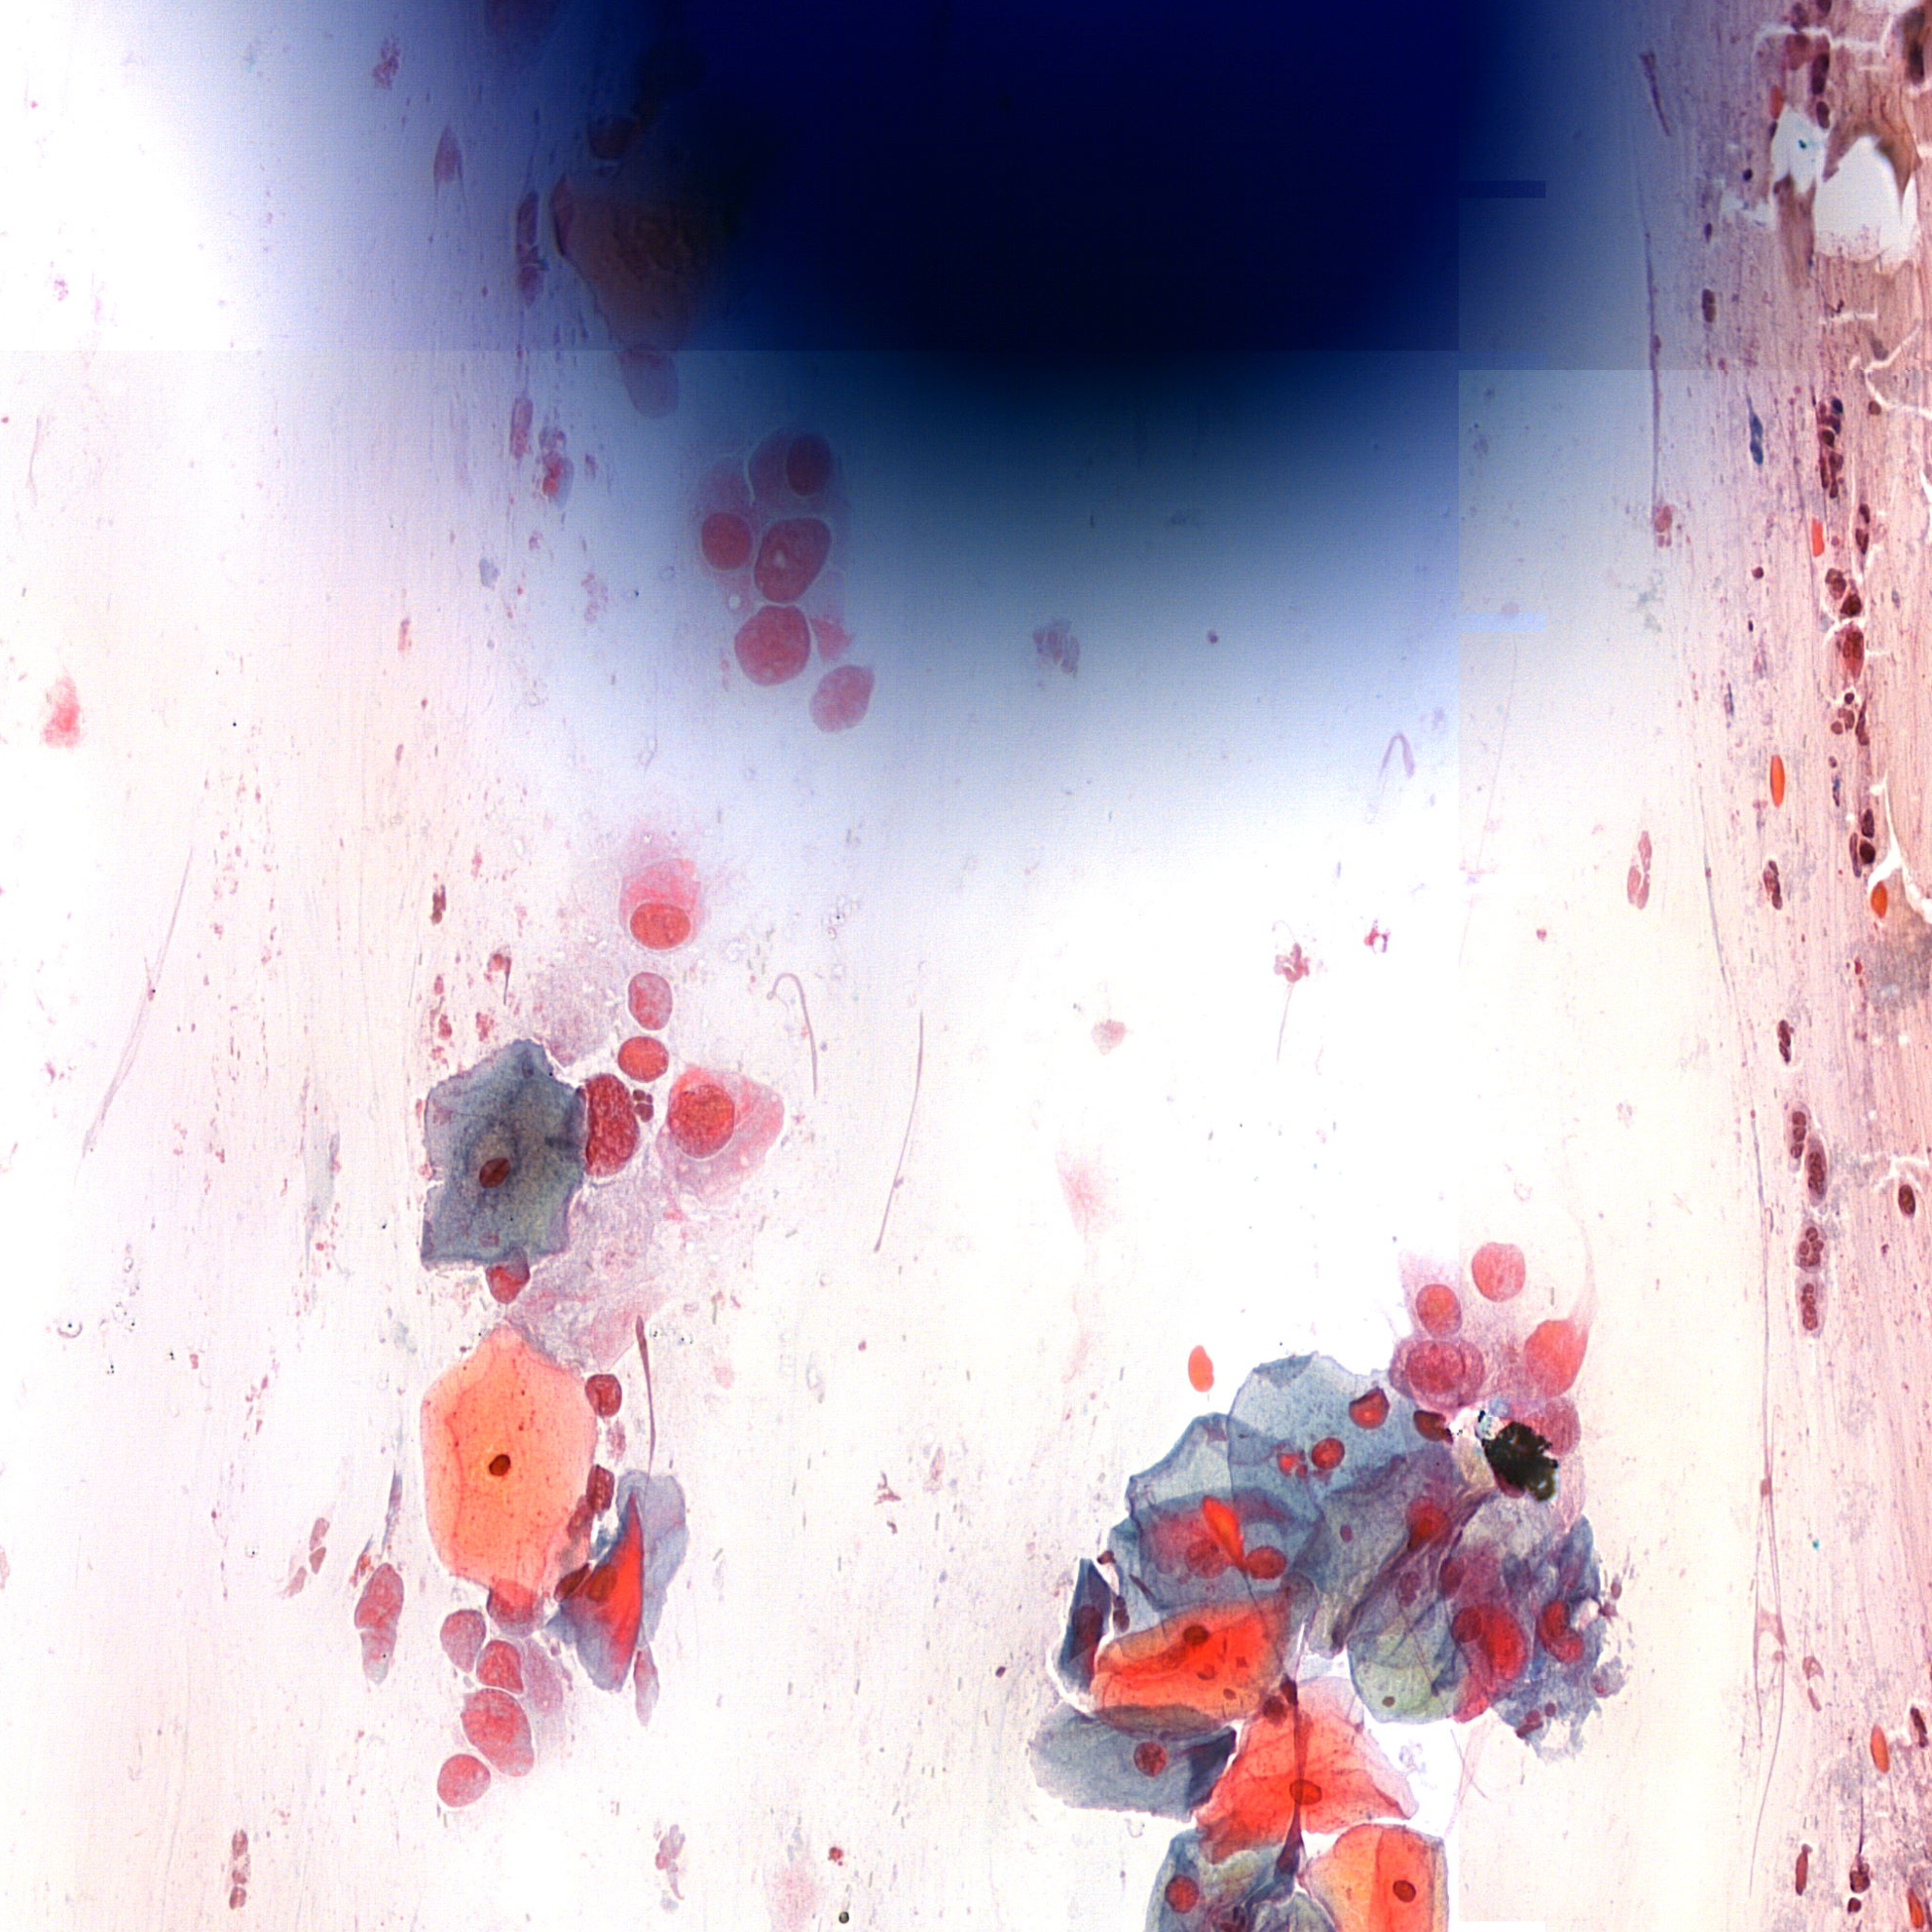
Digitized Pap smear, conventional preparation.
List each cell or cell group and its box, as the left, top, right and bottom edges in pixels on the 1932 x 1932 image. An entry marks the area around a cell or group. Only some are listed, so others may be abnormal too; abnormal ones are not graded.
1. No epithelial abnormality (NILM): left=335, top=961, right=709, bottom=1357
2. No epithelial abnormality (NILM): left=945, top=1608, right=1320, bottom=1901